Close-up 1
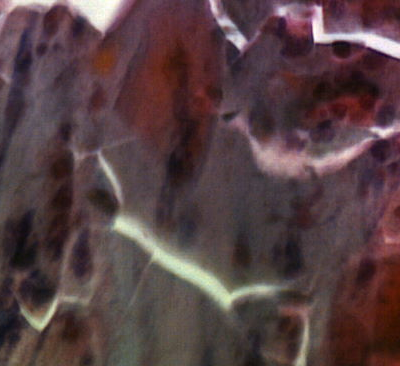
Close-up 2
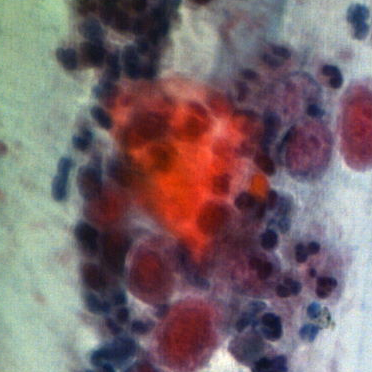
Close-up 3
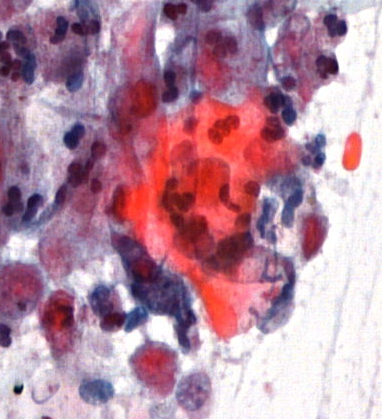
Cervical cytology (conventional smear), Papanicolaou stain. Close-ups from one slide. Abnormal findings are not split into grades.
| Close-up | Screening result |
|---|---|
| 1 | not suitable for evaluation |
| 2 | epithelial cell abnormality |
| 3 | epithelial cell abnormality |